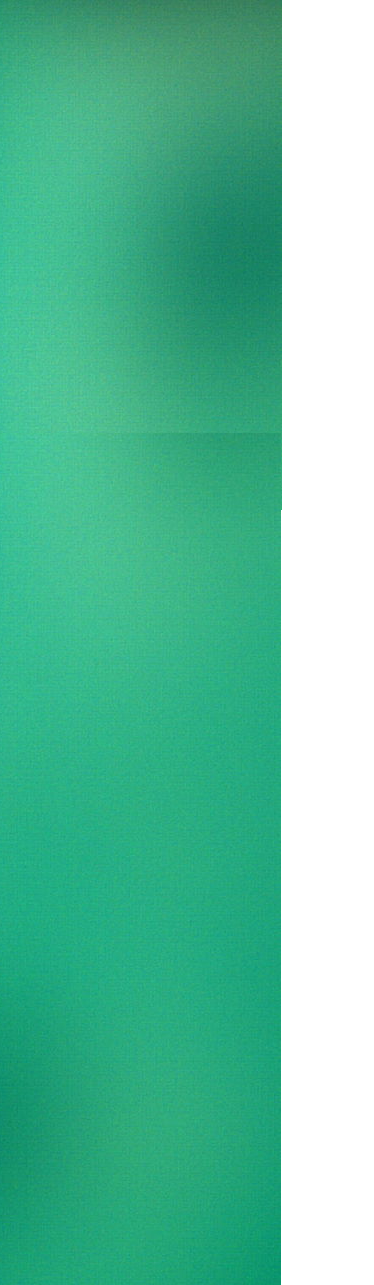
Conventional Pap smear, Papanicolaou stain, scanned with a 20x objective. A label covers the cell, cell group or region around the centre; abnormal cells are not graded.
Screening result: not interpretable